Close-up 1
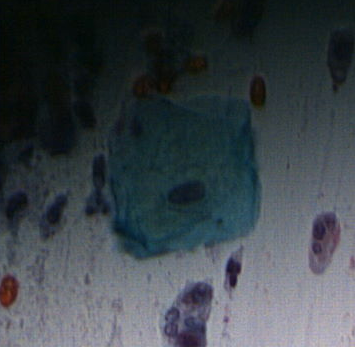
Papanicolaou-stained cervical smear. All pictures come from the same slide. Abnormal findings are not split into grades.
Screening result: not suitable for evaluation
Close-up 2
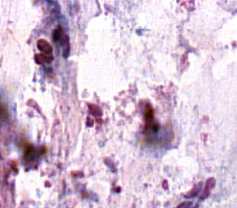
Screening result: not suitable for evaluation
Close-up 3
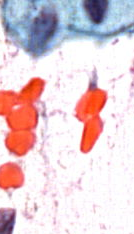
Screening result: not suitable for evaluation
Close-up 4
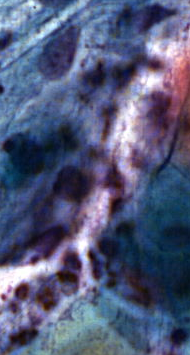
Screening result: not suitable for evaluation
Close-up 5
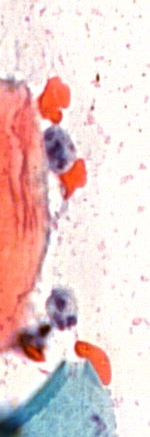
Screening result: not suitable for evaluation